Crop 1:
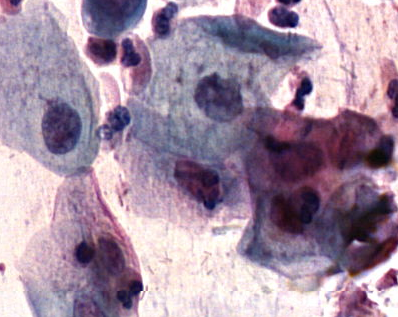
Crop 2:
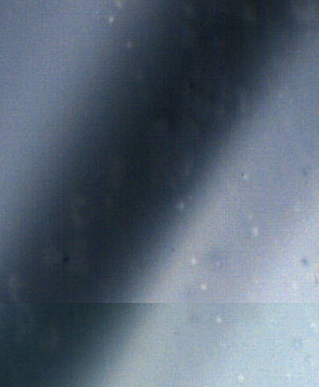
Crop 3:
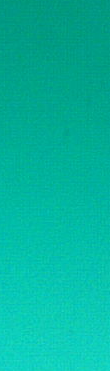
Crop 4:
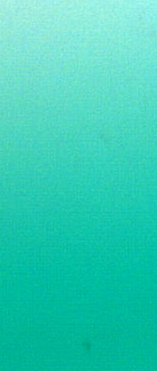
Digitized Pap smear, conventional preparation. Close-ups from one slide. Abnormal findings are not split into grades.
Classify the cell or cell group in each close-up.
Crop 1: epithelial cell abnormality
Crop 2: not suitable for evaluation
Crop 3: not suitable for evaluation
Crop 4: not suitable for evaluation